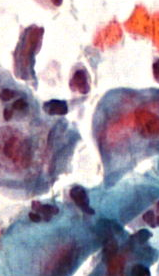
Digitized Pap smear, conventional preparation.
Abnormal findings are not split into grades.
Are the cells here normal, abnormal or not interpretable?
Interpretation: normal, NILM.